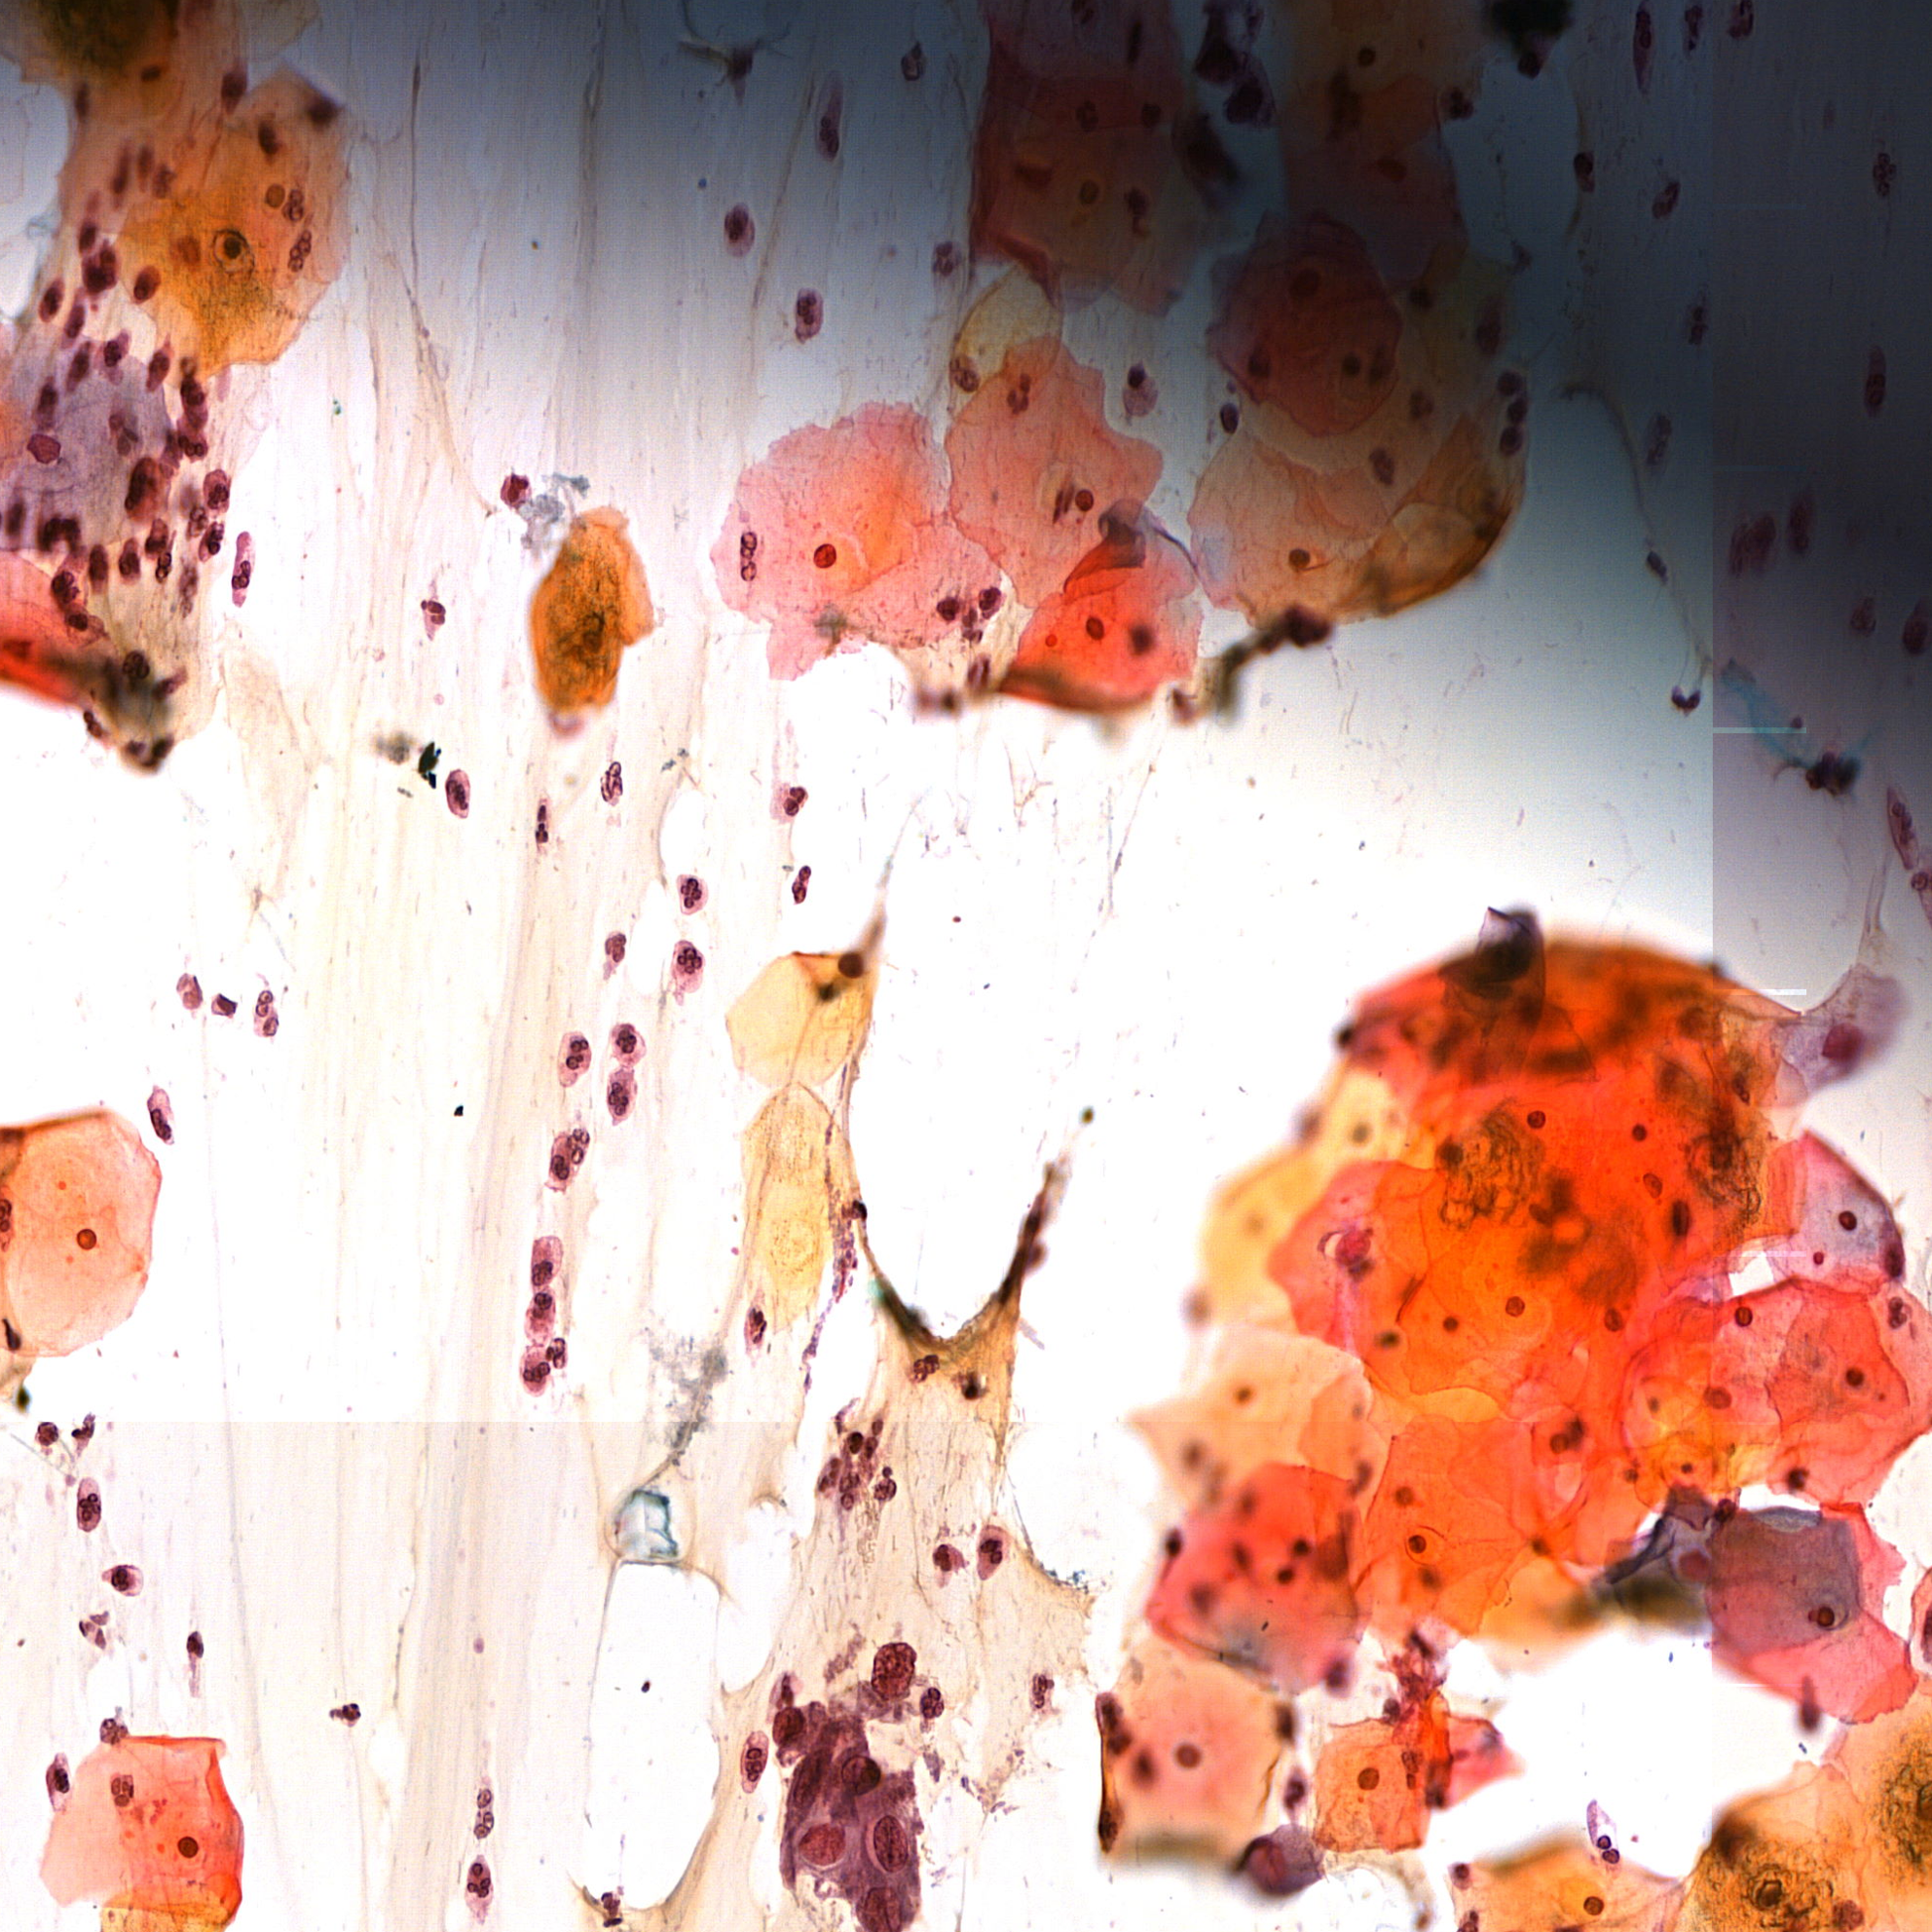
Papanicolaou-stained cervical smear.
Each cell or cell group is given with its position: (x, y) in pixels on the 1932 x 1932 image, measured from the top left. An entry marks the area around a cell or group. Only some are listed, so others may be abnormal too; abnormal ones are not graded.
Normal, NILM at (1866, 1219)
Normal, NILM at (1709, 1582)
Abnormal cells (epithelial cell abnormality) at (853, 1789)
Normal, NILM at (1198, 1870)